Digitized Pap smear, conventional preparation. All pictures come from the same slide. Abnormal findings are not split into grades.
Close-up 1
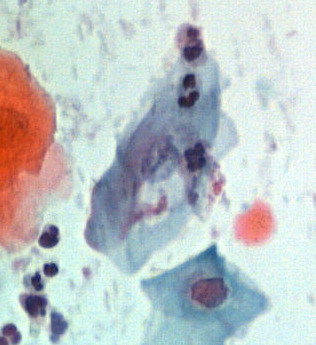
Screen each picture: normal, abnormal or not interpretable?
Seen here: negative for intraepithelial lesion or malignancy (NILM).
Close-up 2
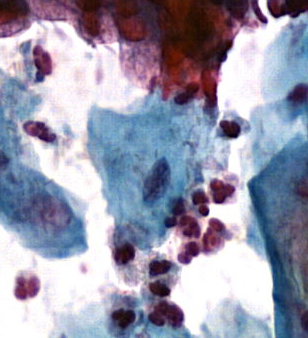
Seen here: negative for intraepithelial lesion or malignancy (NILM).
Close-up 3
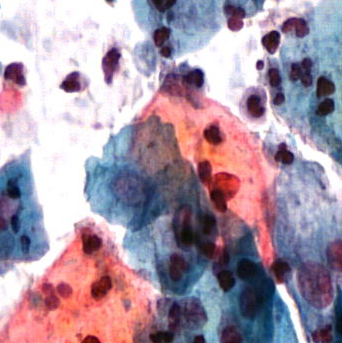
Interpretation: negative for intraepithelial lesion or malignancy (NILM).
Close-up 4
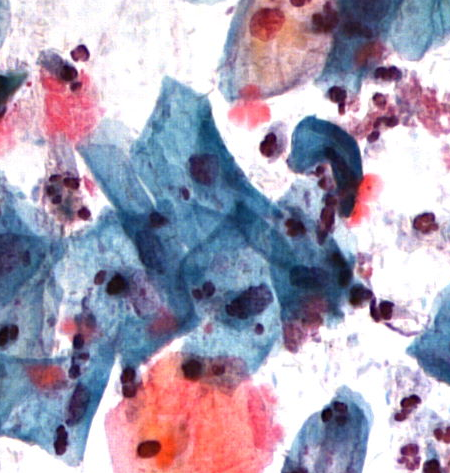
Negative for intraepithelial lesion or malignancy (NILM).
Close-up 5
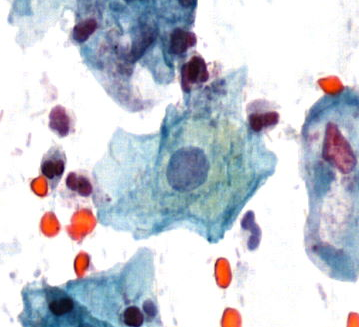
Epithelial cell abnormality.
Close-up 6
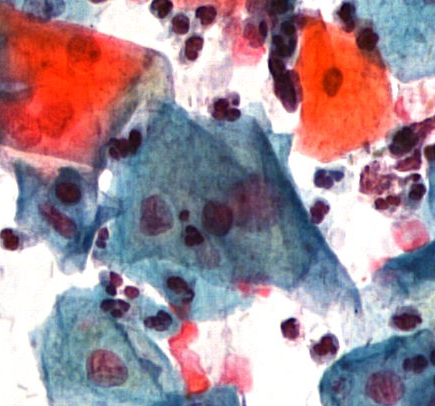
Read as negative for intraepithelial lesion or malignancy (NILM).
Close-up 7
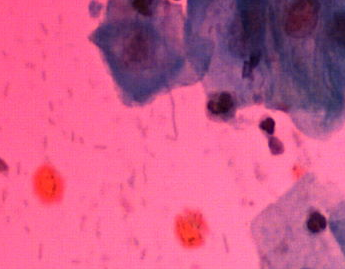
Classified as unsuitable for assessment.
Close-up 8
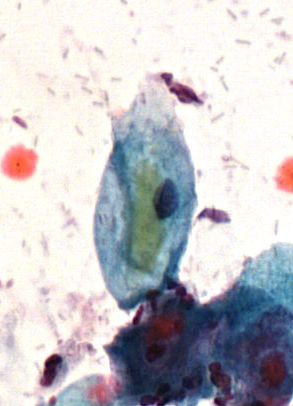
Classified as negative for intraepithelial lesion or malignancy (NILM).